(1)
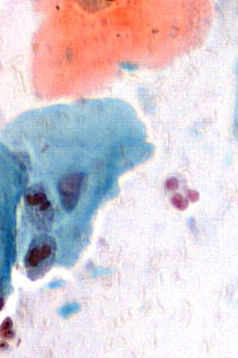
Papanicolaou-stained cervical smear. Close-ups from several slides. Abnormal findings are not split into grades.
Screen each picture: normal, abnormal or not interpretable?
Classified as normal, NILM.
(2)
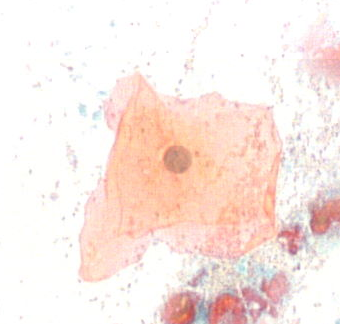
Classified as normal, NILM.
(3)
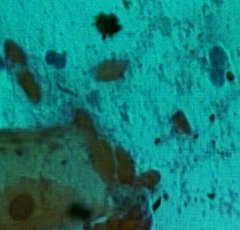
Interpretation: unsuitable for assessment.
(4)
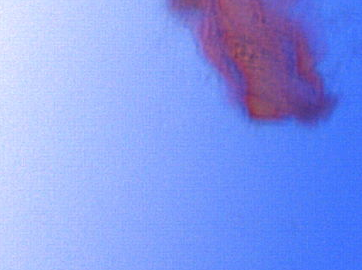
Seen here: unsuitable for assessment.
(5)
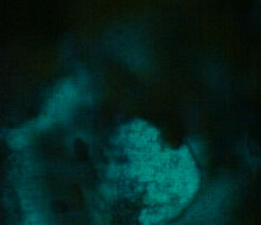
Classified as unsuitable for assessment.